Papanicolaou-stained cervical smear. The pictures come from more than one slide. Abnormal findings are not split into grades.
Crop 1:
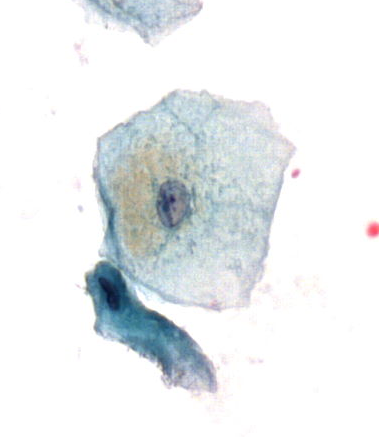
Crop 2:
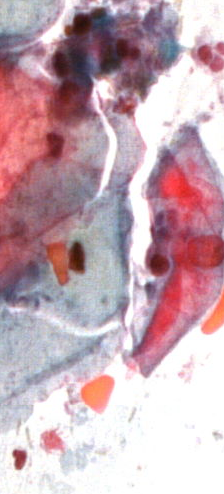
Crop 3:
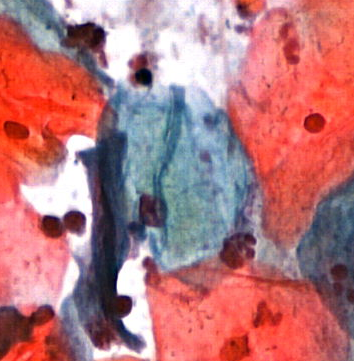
Crop 1: no epithelial abnormality (NILM)
Crop 2: unsuitable for assessment
Crop 3: no epithelial abnormality (NILM)